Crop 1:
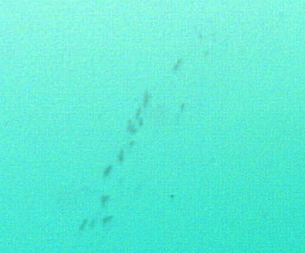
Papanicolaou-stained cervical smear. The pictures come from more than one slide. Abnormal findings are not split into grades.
Screening result: not suitable for evaluation
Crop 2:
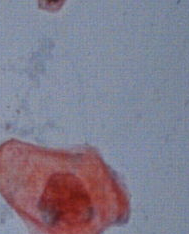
Screening result: epithelial cell abnormality
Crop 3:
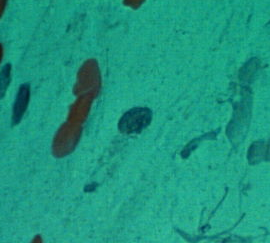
Screening result: not suitable for evaluation